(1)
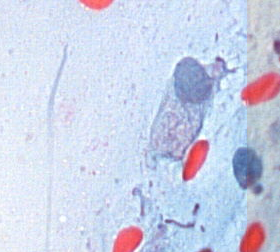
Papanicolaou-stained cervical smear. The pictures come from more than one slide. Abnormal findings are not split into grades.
Seen here: normal, NILM.
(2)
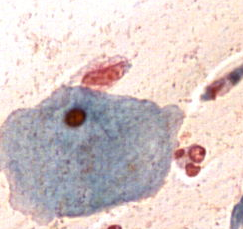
Normal, NILM.